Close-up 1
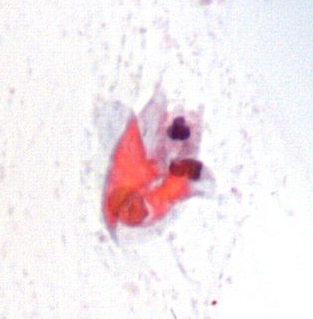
Conventional Pap smear, Papanicolaou stain, scanned with a 20x objective.
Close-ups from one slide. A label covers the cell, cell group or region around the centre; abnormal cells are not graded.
{"screening_result": "not interpretable"}
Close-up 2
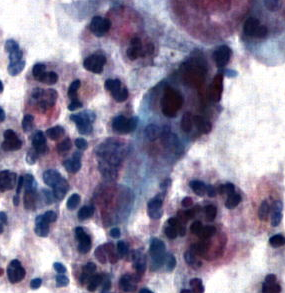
{"screening_result": "not interpretable"}
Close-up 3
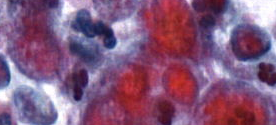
{"screening_result": "abnormal cells (epithelial cell abnormality)"}
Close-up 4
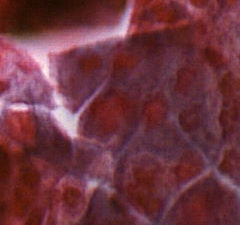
{"screening_result": "not interpretable"}
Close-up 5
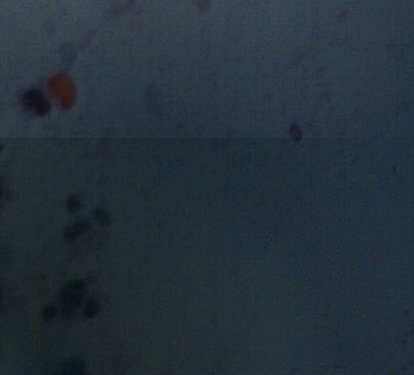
{"screening_result": "not interpretable"}
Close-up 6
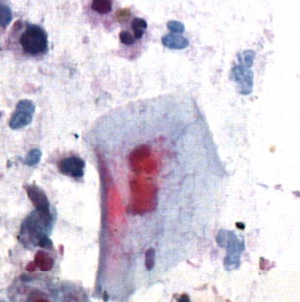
{"screening_result": "abnormal cells (epithelial cell abnormality)"}
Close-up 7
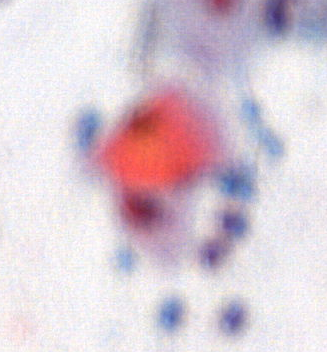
{"screening_result": "not interpretable"}
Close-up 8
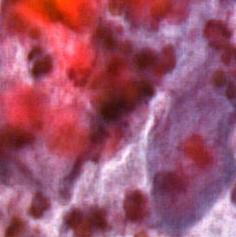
{"screening_result": "not interpretable"}